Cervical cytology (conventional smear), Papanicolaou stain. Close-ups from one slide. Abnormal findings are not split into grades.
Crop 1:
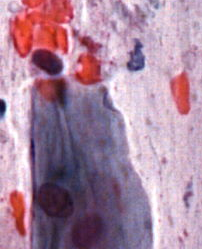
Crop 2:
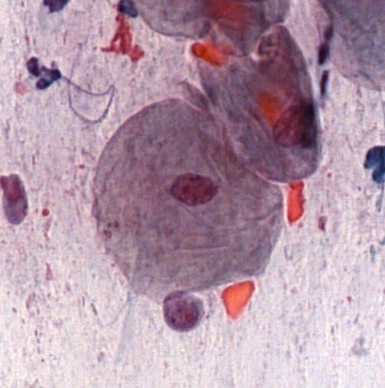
Crop 1: normal cells (NILM)
Crop 2: normal cells (NILM)